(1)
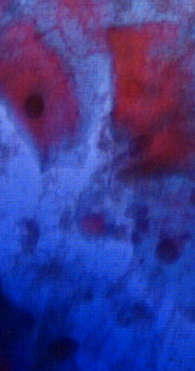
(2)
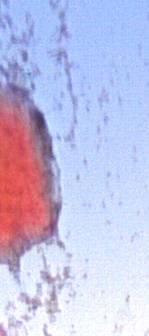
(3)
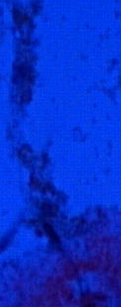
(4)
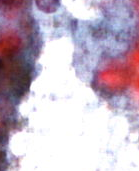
Digitized Pap smear, conventional preparation.
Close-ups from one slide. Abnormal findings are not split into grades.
Image 1: not suitable for evaluation
Image 2: not suitable for evaluation
Image 3: not suitable for evaluation
Image 4: not suitable for evaluation